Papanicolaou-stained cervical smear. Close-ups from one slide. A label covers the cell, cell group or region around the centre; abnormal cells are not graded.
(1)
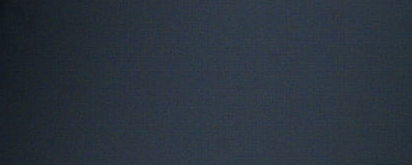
Screening result: not interpretable
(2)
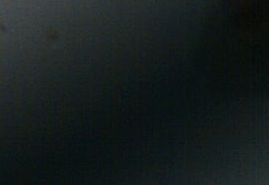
Screening result: not interpretable
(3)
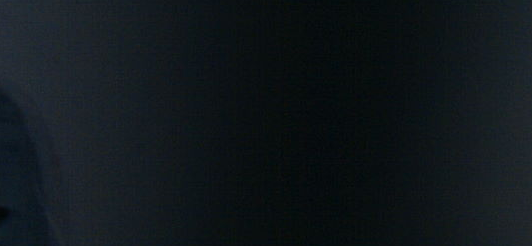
Screening result: not interpretable
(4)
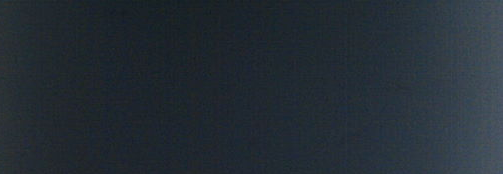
Screening result: not interpretable
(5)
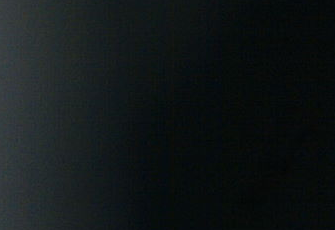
Screening result: not interpretable
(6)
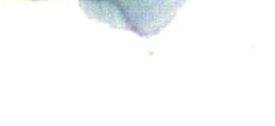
Screening result: not interpretable
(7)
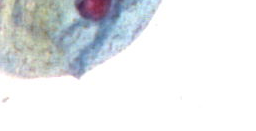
Screening result: not interpretable
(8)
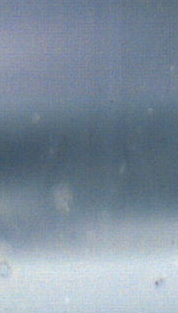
Screening result: not interpretable